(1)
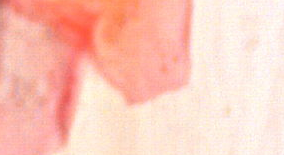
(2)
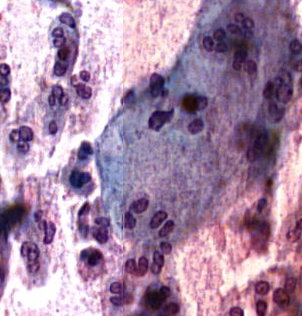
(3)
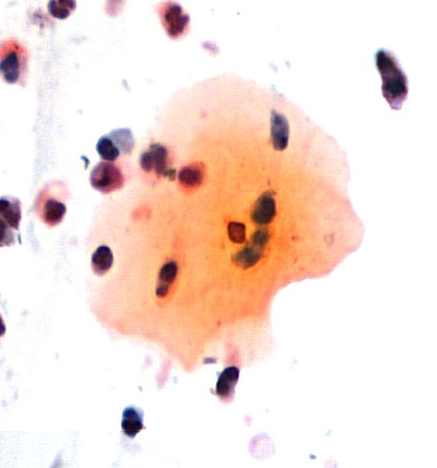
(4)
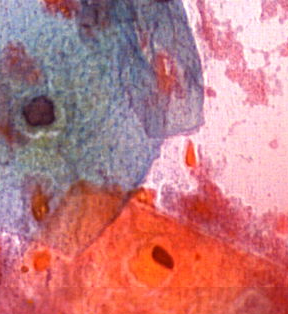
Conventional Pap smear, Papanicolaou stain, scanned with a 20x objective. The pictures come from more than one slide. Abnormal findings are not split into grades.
Image 1: not suitable for evaluation
Image 2: normal cells (NILM)
Image 3: normal cells (NILM)
Image 4: normal cells (NILM)